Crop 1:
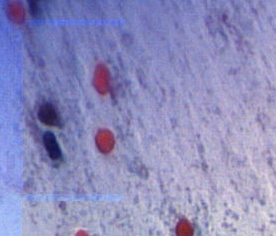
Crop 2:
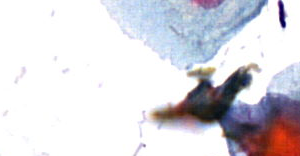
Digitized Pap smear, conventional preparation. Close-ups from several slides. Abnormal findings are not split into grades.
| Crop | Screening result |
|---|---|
| 1 | unsuitable for assessment |
| 2 | unsuitable for assessment |